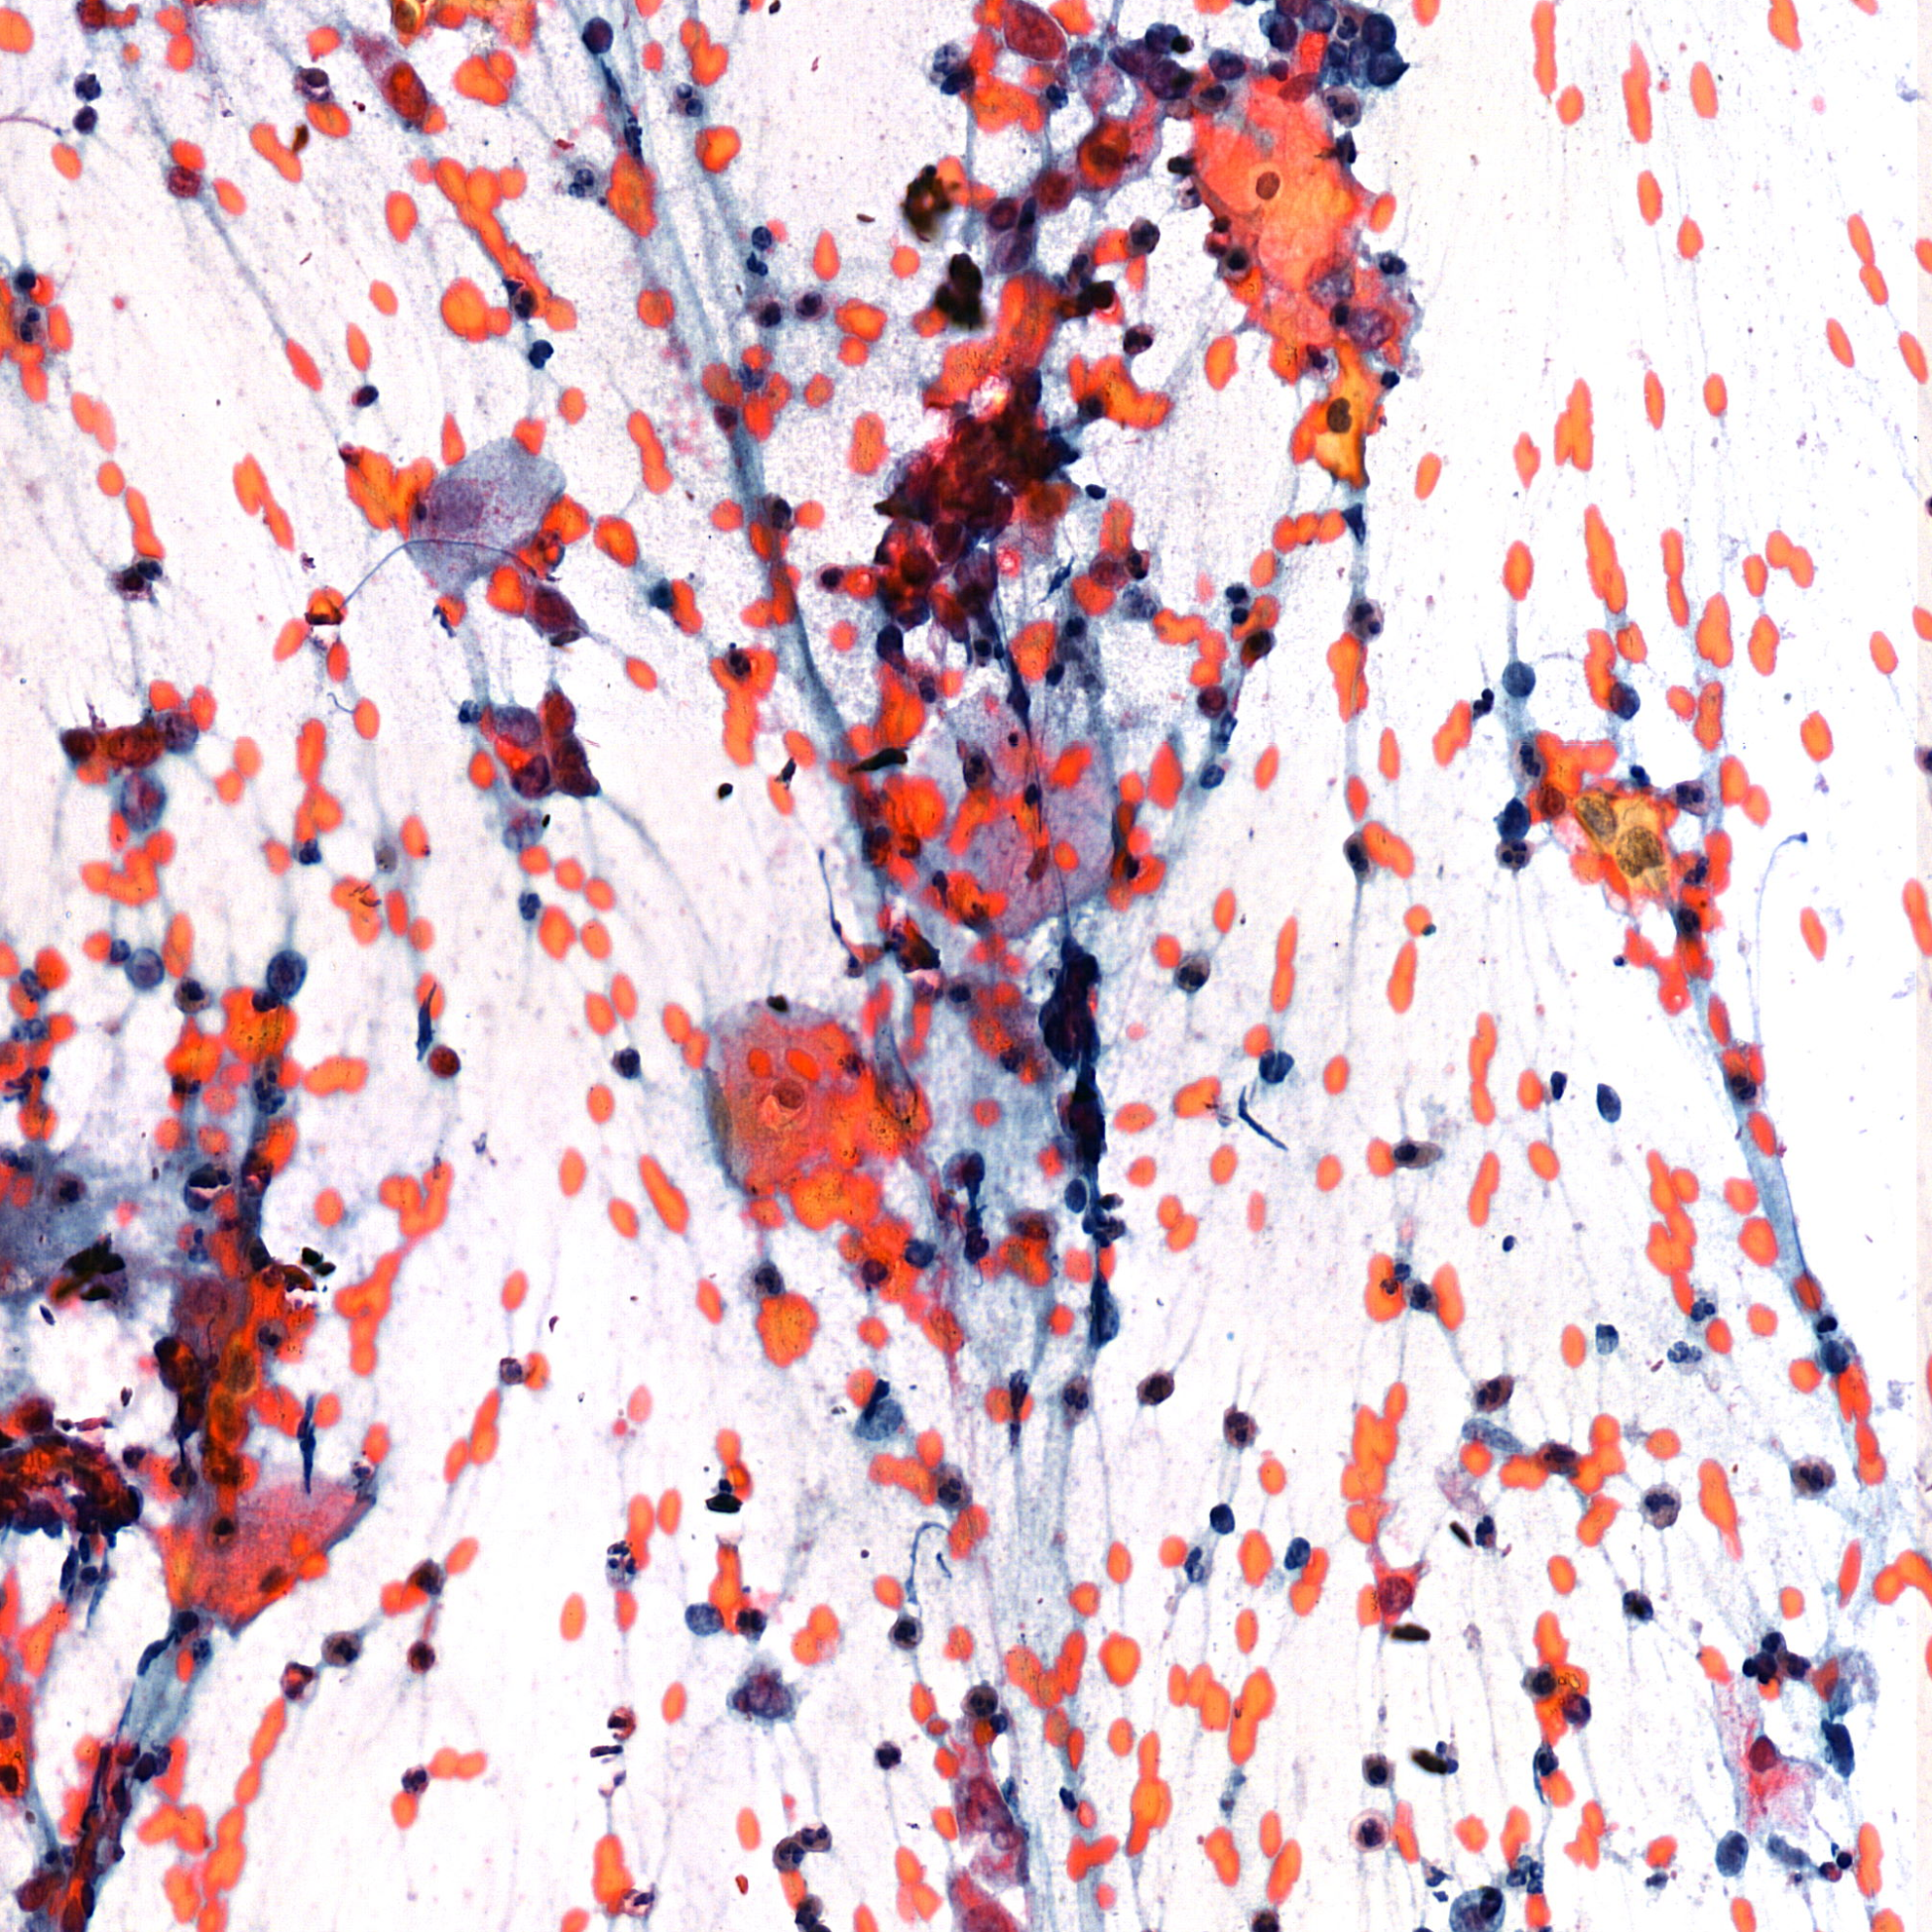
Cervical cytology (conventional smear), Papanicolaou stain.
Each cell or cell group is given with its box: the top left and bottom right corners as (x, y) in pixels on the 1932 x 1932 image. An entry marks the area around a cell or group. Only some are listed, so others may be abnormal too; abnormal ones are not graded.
Abnormal epithelial cells: (894, 0), (1179, 162); (1429, 642), (1835, 1019); (157, 1189), (385, 1432)